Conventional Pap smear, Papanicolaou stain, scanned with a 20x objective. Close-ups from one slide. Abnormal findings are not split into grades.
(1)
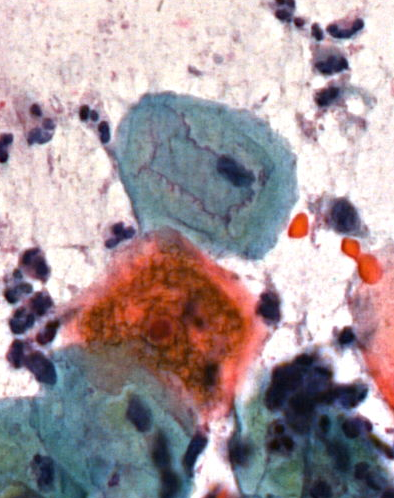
Interpretation: negative for intraepithelial lesion or malignancy (NILM).
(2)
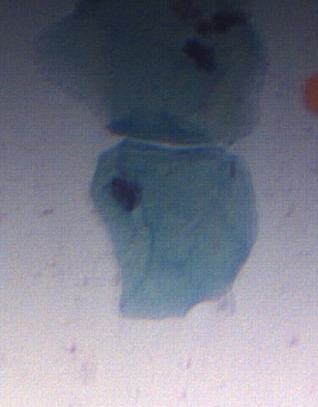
Negative for intraepithelial lesion or malignancy (NILM).
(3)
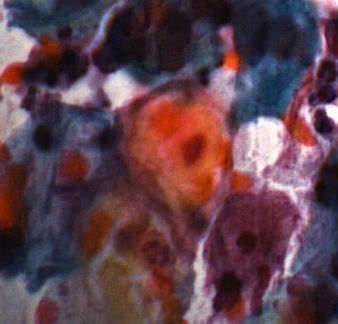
Interpretation: negative for intraepithelial lesion or malignancy (NILM).
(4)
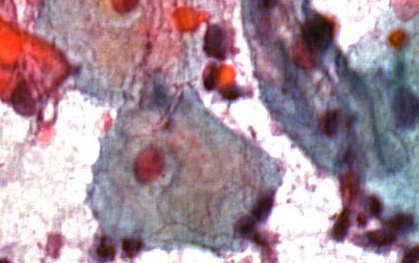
Negative for intraepithelial lesion or malignancy (NILM).
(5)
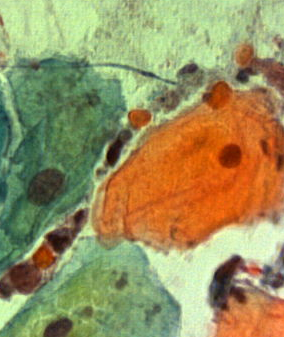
Read as negative for intraepithelial lesion or malignancy (NILM).